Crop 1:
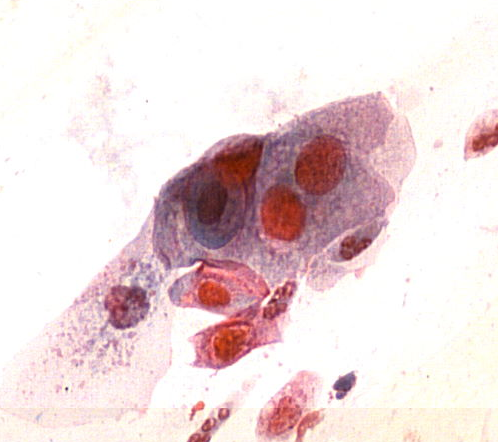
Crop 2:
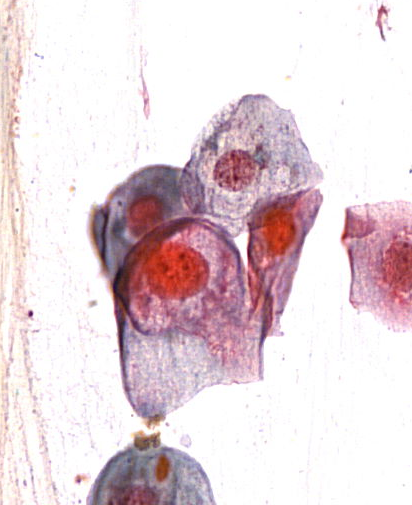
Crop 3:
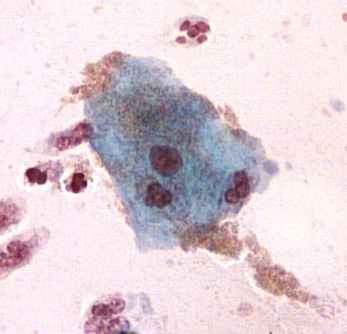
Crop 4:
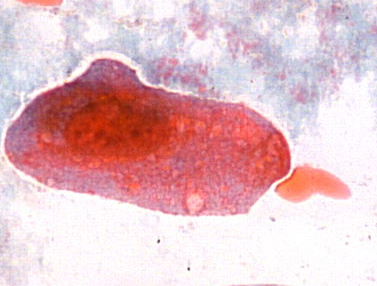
Digitized Pap smear, conventional preparation.
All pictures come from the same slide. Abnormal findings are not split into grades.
{"crop_1": "abnormal cells (epithelial cell abnormality)", "crop_2": "abnormal cells (epithelial cell abnormality)", "crop_3": "normal cells (NILM)", "crop_4": "abnormal cells (epithelial cell abnormality)"}